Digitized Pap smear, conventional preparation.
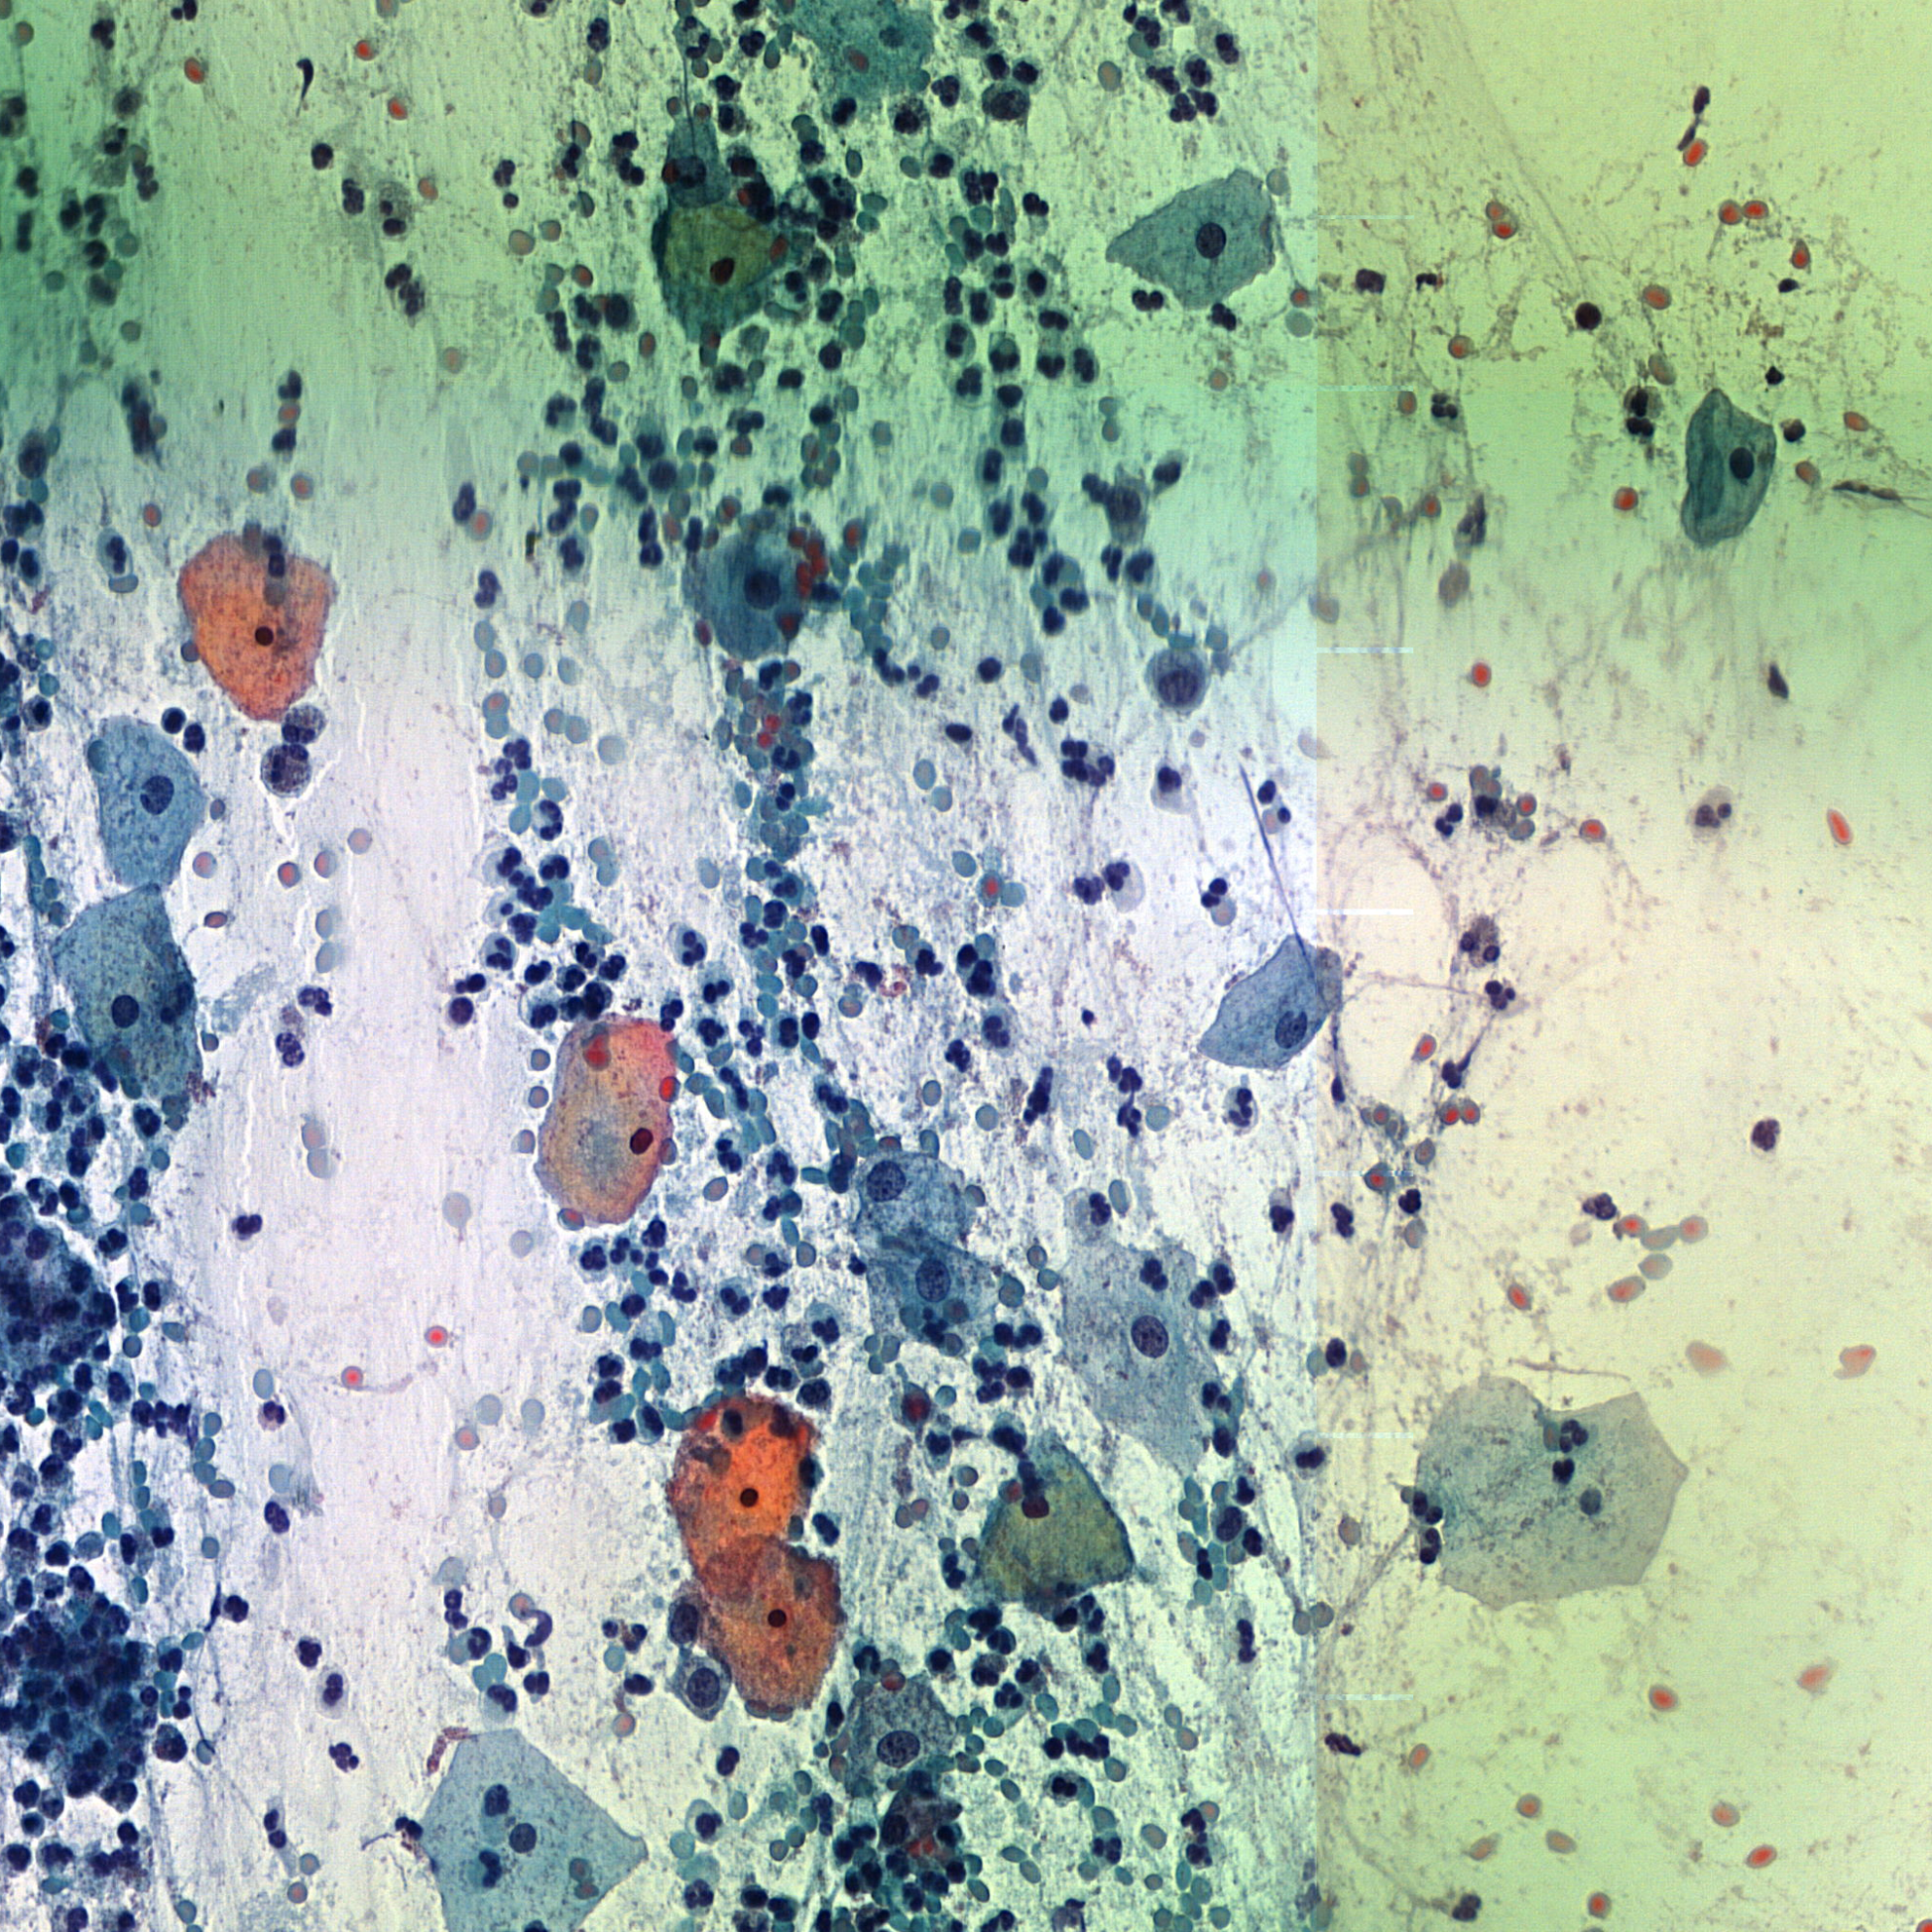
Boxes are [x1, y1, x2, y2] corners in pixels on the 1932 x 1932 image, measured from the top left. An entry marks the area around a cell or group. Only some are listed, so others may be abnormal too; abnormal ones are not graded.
Not interpretable at [696, 0, 1026, 201]
Normal cells (NILM) at [1016, 87, 1362, 396]
Normal cells (NILM) at [1597, 313, 1866, 628]
Normal cells (NILM) at [600, 449, 896, 741]
Normal cells (NILM) at [760, 1049, 1086, 1436]